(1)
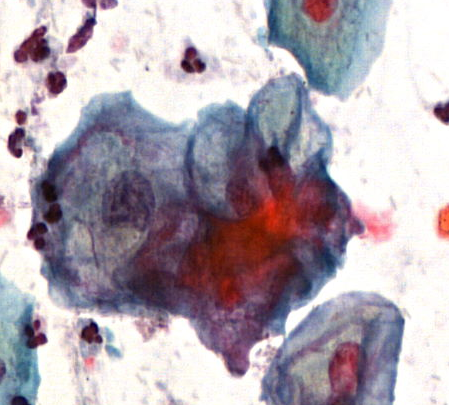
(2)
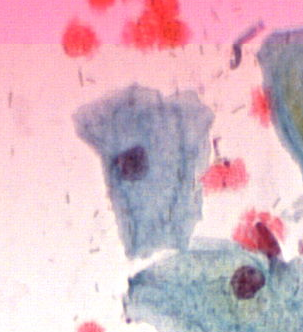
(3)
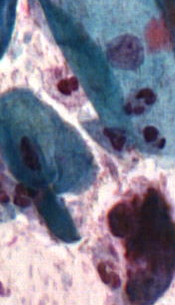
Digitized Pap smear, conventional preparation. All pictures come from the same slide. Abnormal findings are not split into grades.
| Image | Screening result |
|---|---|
| 1 | epithelial cell abnormality |
| 2 | normal, NILM |
| 3 | normal, NILM |